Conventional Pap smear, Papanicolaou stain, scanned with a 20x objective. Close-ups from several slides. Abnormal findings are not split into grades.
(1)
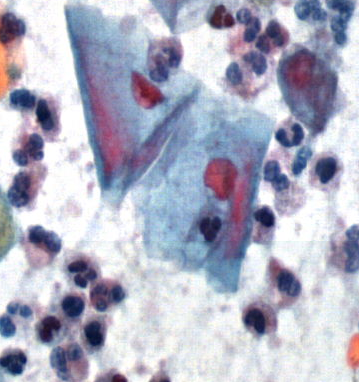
Seen here: unsuitable for assessment.
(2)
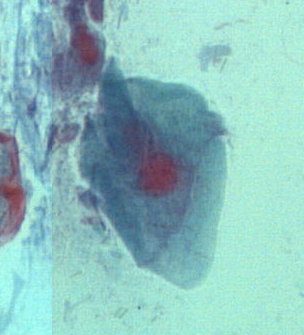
Seen here: negative for intraepithelial lesion or malignancy (NILM).
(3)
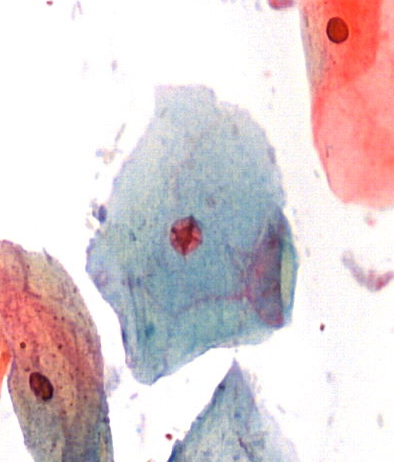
Read as negative for intraepithelial lesion or malignancy (NILM).